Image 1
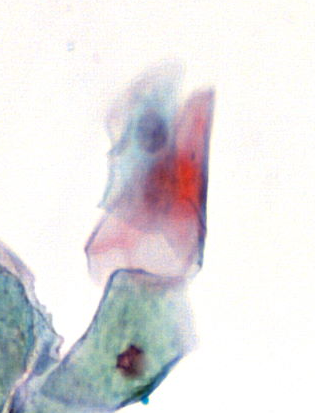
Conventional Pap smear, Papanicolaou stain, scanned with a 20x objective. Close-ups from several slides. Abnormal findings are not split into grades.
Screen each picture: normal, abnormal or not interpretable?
Seen here: negative for intraepithelial lesion or malignancy (NILM).
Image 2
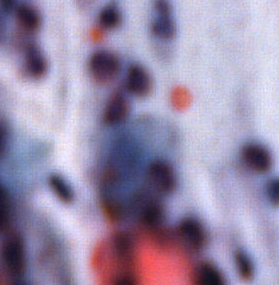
Classified as not interpretable.
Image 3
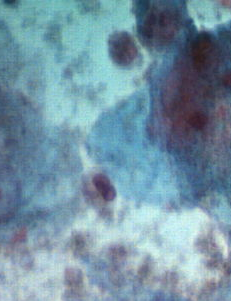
Interpretation: not interpretable.
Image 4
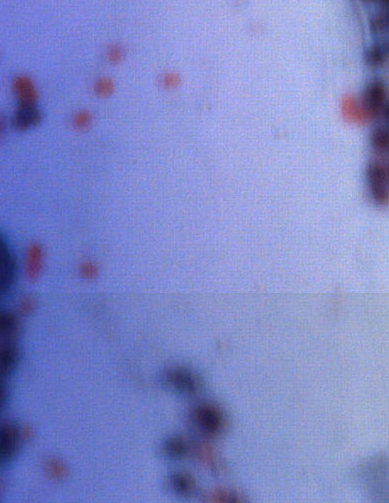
Read as not interpretable.